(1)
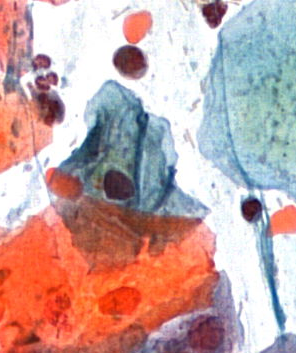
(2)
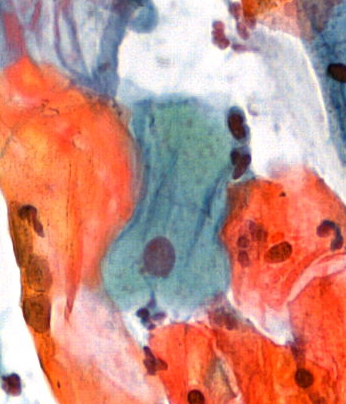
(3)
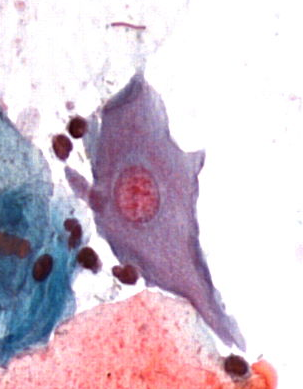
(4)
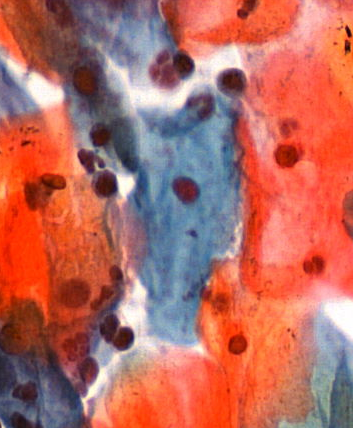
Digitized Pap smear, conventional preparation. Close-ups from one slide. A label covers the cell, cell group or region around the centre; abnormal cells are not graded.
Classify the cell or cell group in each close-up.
Image 1: negative for intraepithelial lesion or malignancy (NILM)
Image 2: negative for intraepithelial lesion or malignancy (NILM)
Image 3: epithelial cell abnormality
Image 4: not interpretable